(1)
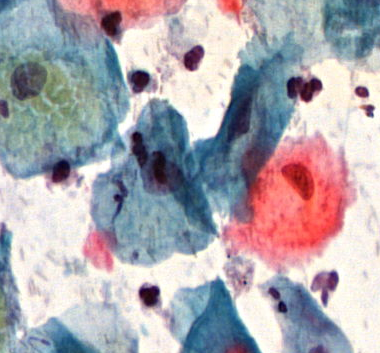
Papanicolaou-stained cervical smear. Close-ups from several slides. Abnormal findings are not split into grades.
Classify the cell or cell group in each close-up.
Negative for intraepithelial lesion or malignancy (NILM).
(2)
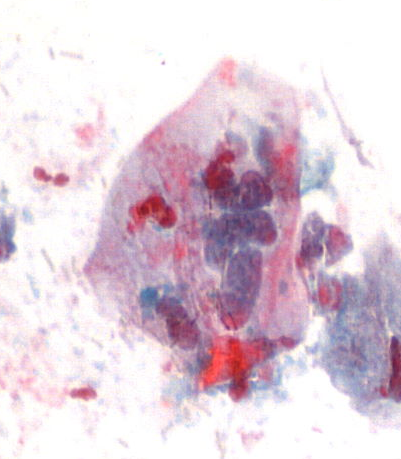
Abnormal epithelial cells.
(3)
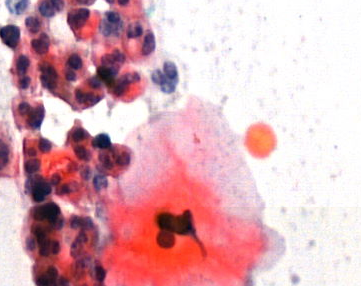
Negative for intraepithelial lesion or malignancy (NILM).
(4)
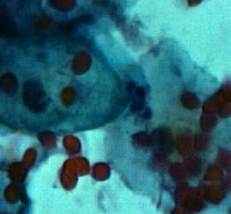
Classified as negative for intraepithelial lesion or malignancy (NILM).
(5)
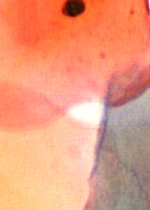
Read as not interpretable.
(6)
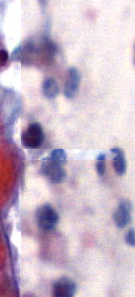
Not interpretable.
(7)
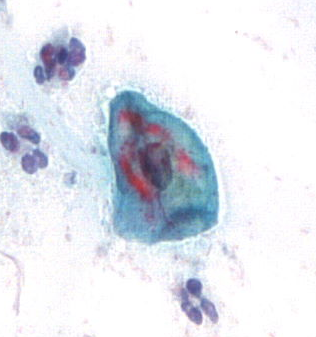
Seen here: negative for intraepithelial lesion or malignancy (NILM).
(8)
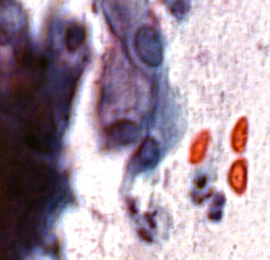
Seen here: not interpretable.